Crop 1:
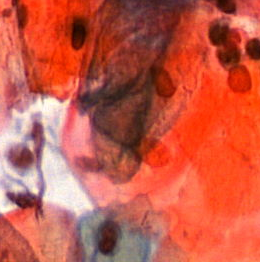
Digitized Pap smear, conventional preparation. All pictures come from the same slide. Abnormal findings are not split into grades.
Screening result: negative for intraepithelial lesion or malignancy (NILM)
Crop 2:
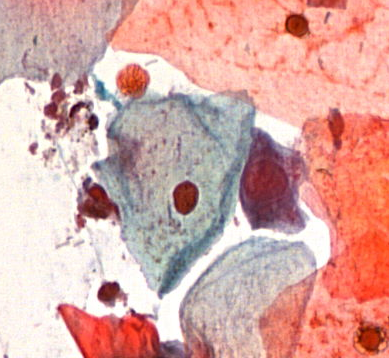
Screening result: abnormal epithelial cells
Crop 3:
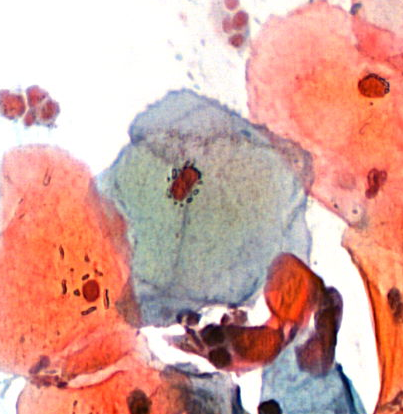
Screening result: negative for intraepithelial lesion or malignancy (NILM)
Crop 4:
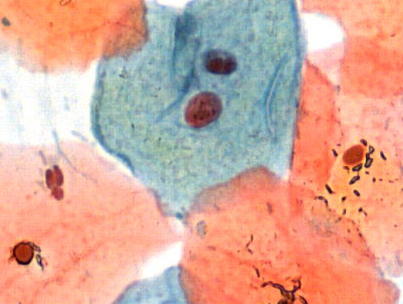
Screening result: negative for intraepithelial lesion or malignancy (NILM)
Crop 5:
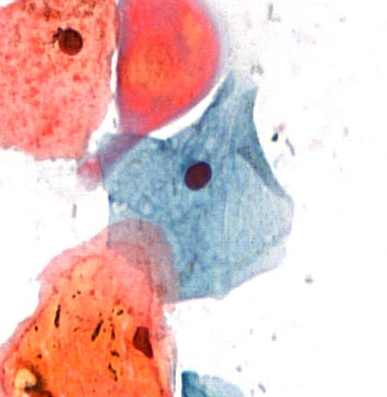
Screening result: negative for intraepithelial lesion or malignancy (NILM)
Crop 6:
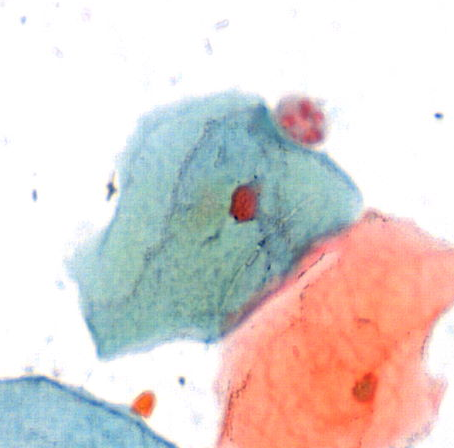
Screening result: negative for intraepithelial lesion or malignancy (NILM)